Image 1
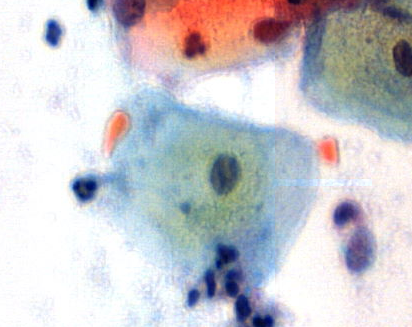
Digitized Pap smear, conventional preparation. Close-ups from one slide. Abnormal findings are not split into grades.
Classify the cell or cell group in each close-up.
Classified as unsuitable for assessment.
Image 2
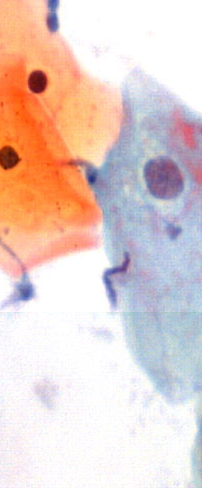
Read as no epithelial abnormality (NILM).
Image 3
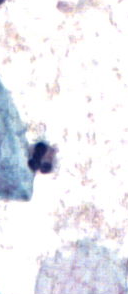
Interpretation: unsuitable for assessment.